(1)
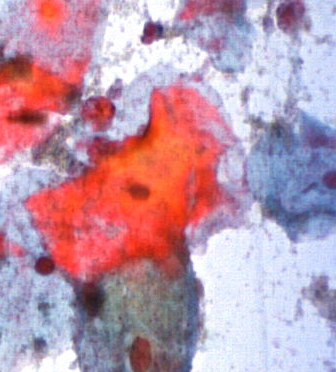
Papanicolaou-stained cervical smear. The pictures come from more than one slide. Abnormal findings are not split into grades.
Screening result: no epithelial abnormality (NILM)
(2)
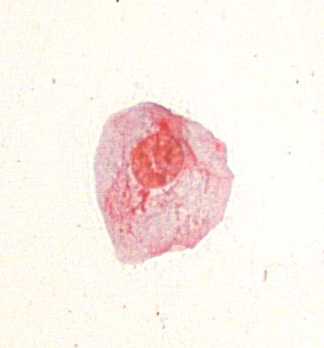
Screening result: epithelial cell abnormality
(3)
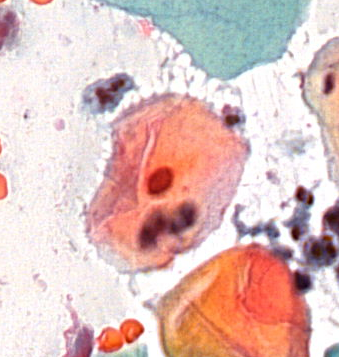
Screening result: no epithelial abnormality (NILM)
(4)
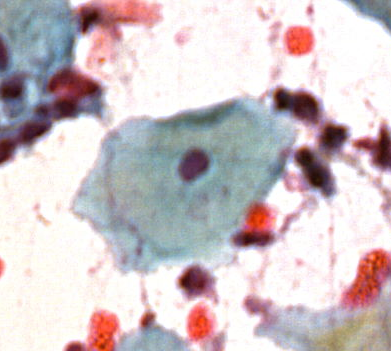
Screening result: no epithelial abnormality (NILM)
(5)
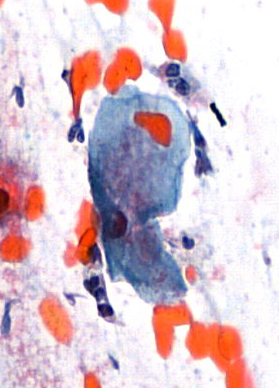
Screening result: no epithelial abnormality (NILM)